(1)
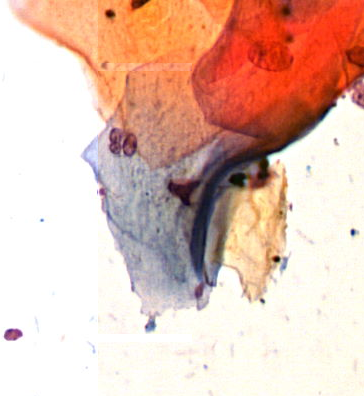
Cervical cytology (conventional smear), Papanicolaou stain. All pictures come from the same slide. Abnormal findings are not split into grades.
Interpretation: no epithelial abnormality (NILM).
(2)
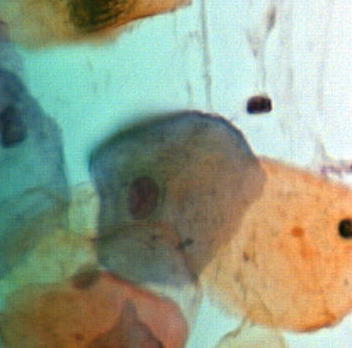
Classified as no epithelial abnormality (NILM).
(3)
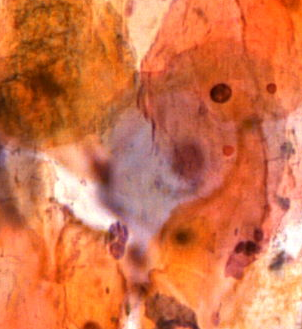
Classified as no epithelial abnormality (NILM).
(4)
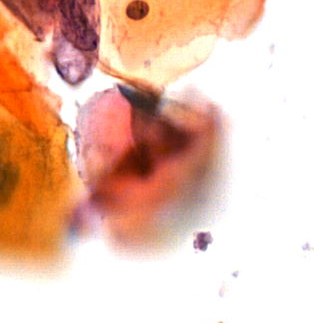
Interpretation: no epithelial abnormality (NILM).
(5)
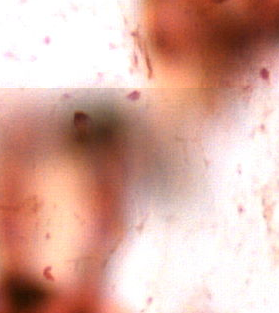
Classified as not suitable for evaluation.
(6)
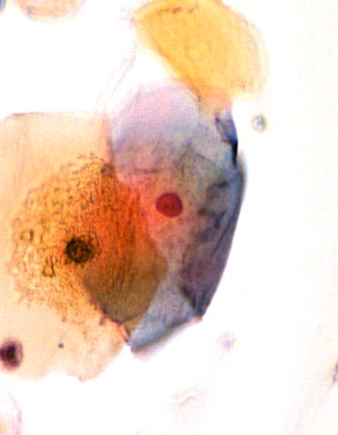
Interpretation: no epithelial abnormality (NILM).